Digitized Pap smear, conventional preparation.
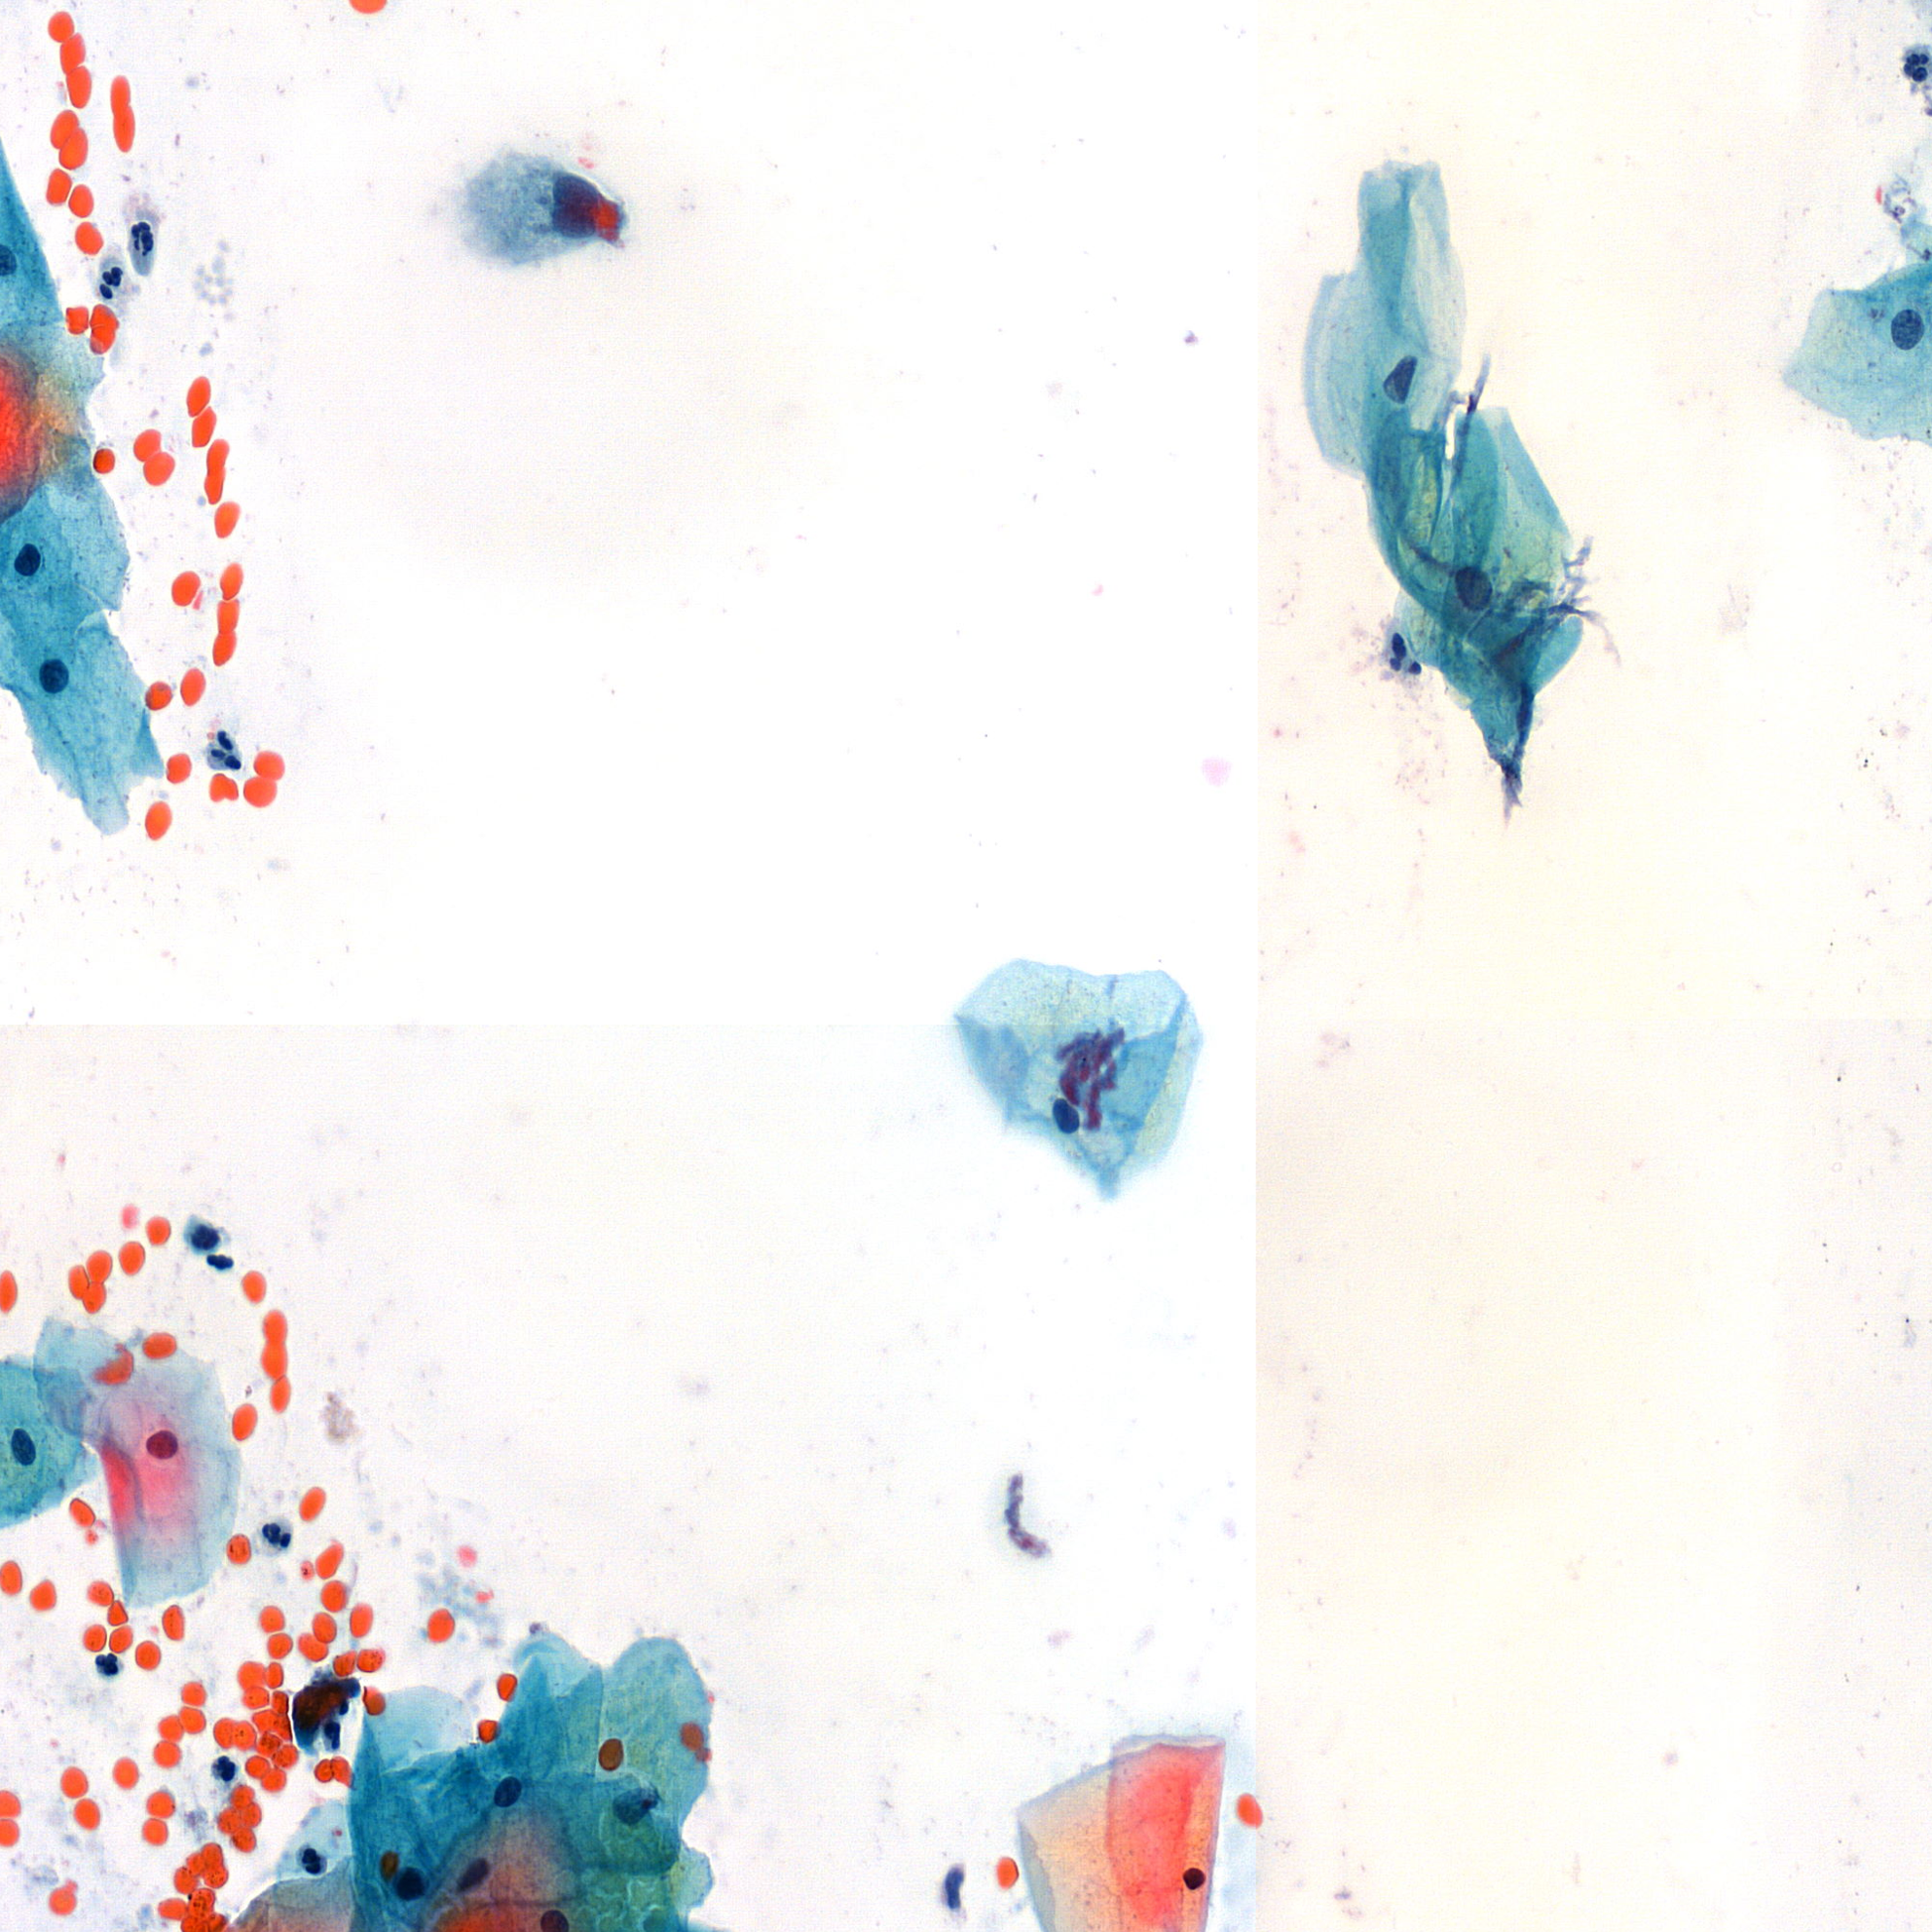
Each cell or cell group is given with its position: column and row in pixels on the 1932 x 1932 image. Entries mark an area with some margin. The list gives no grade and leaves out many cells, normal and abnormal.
Normal cells (NILM): column 1857, row 354; column 1071, row 1069; column 1127, row 1832